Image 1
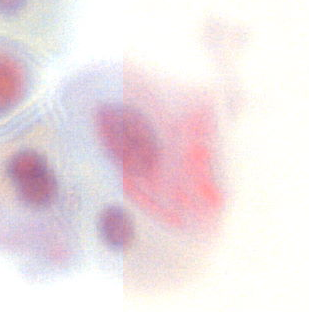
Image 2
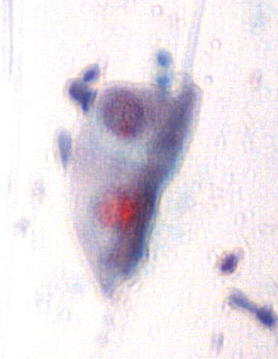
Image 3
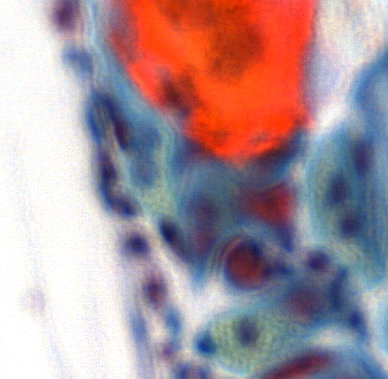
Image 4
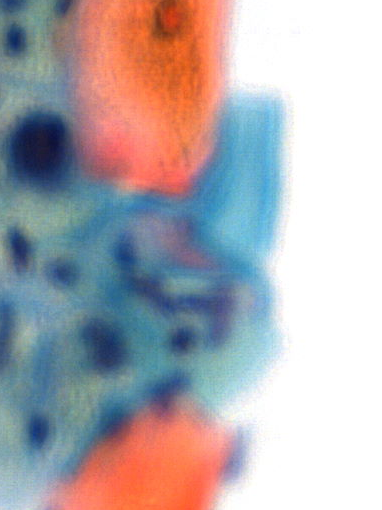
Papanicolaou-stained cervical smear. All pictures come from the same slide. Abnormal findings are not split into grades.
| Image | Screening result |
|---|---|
| 1 | not interpretable |
| 2 | not interpretable |
| 3 | not interpretable |
| 4 | not interpretable |